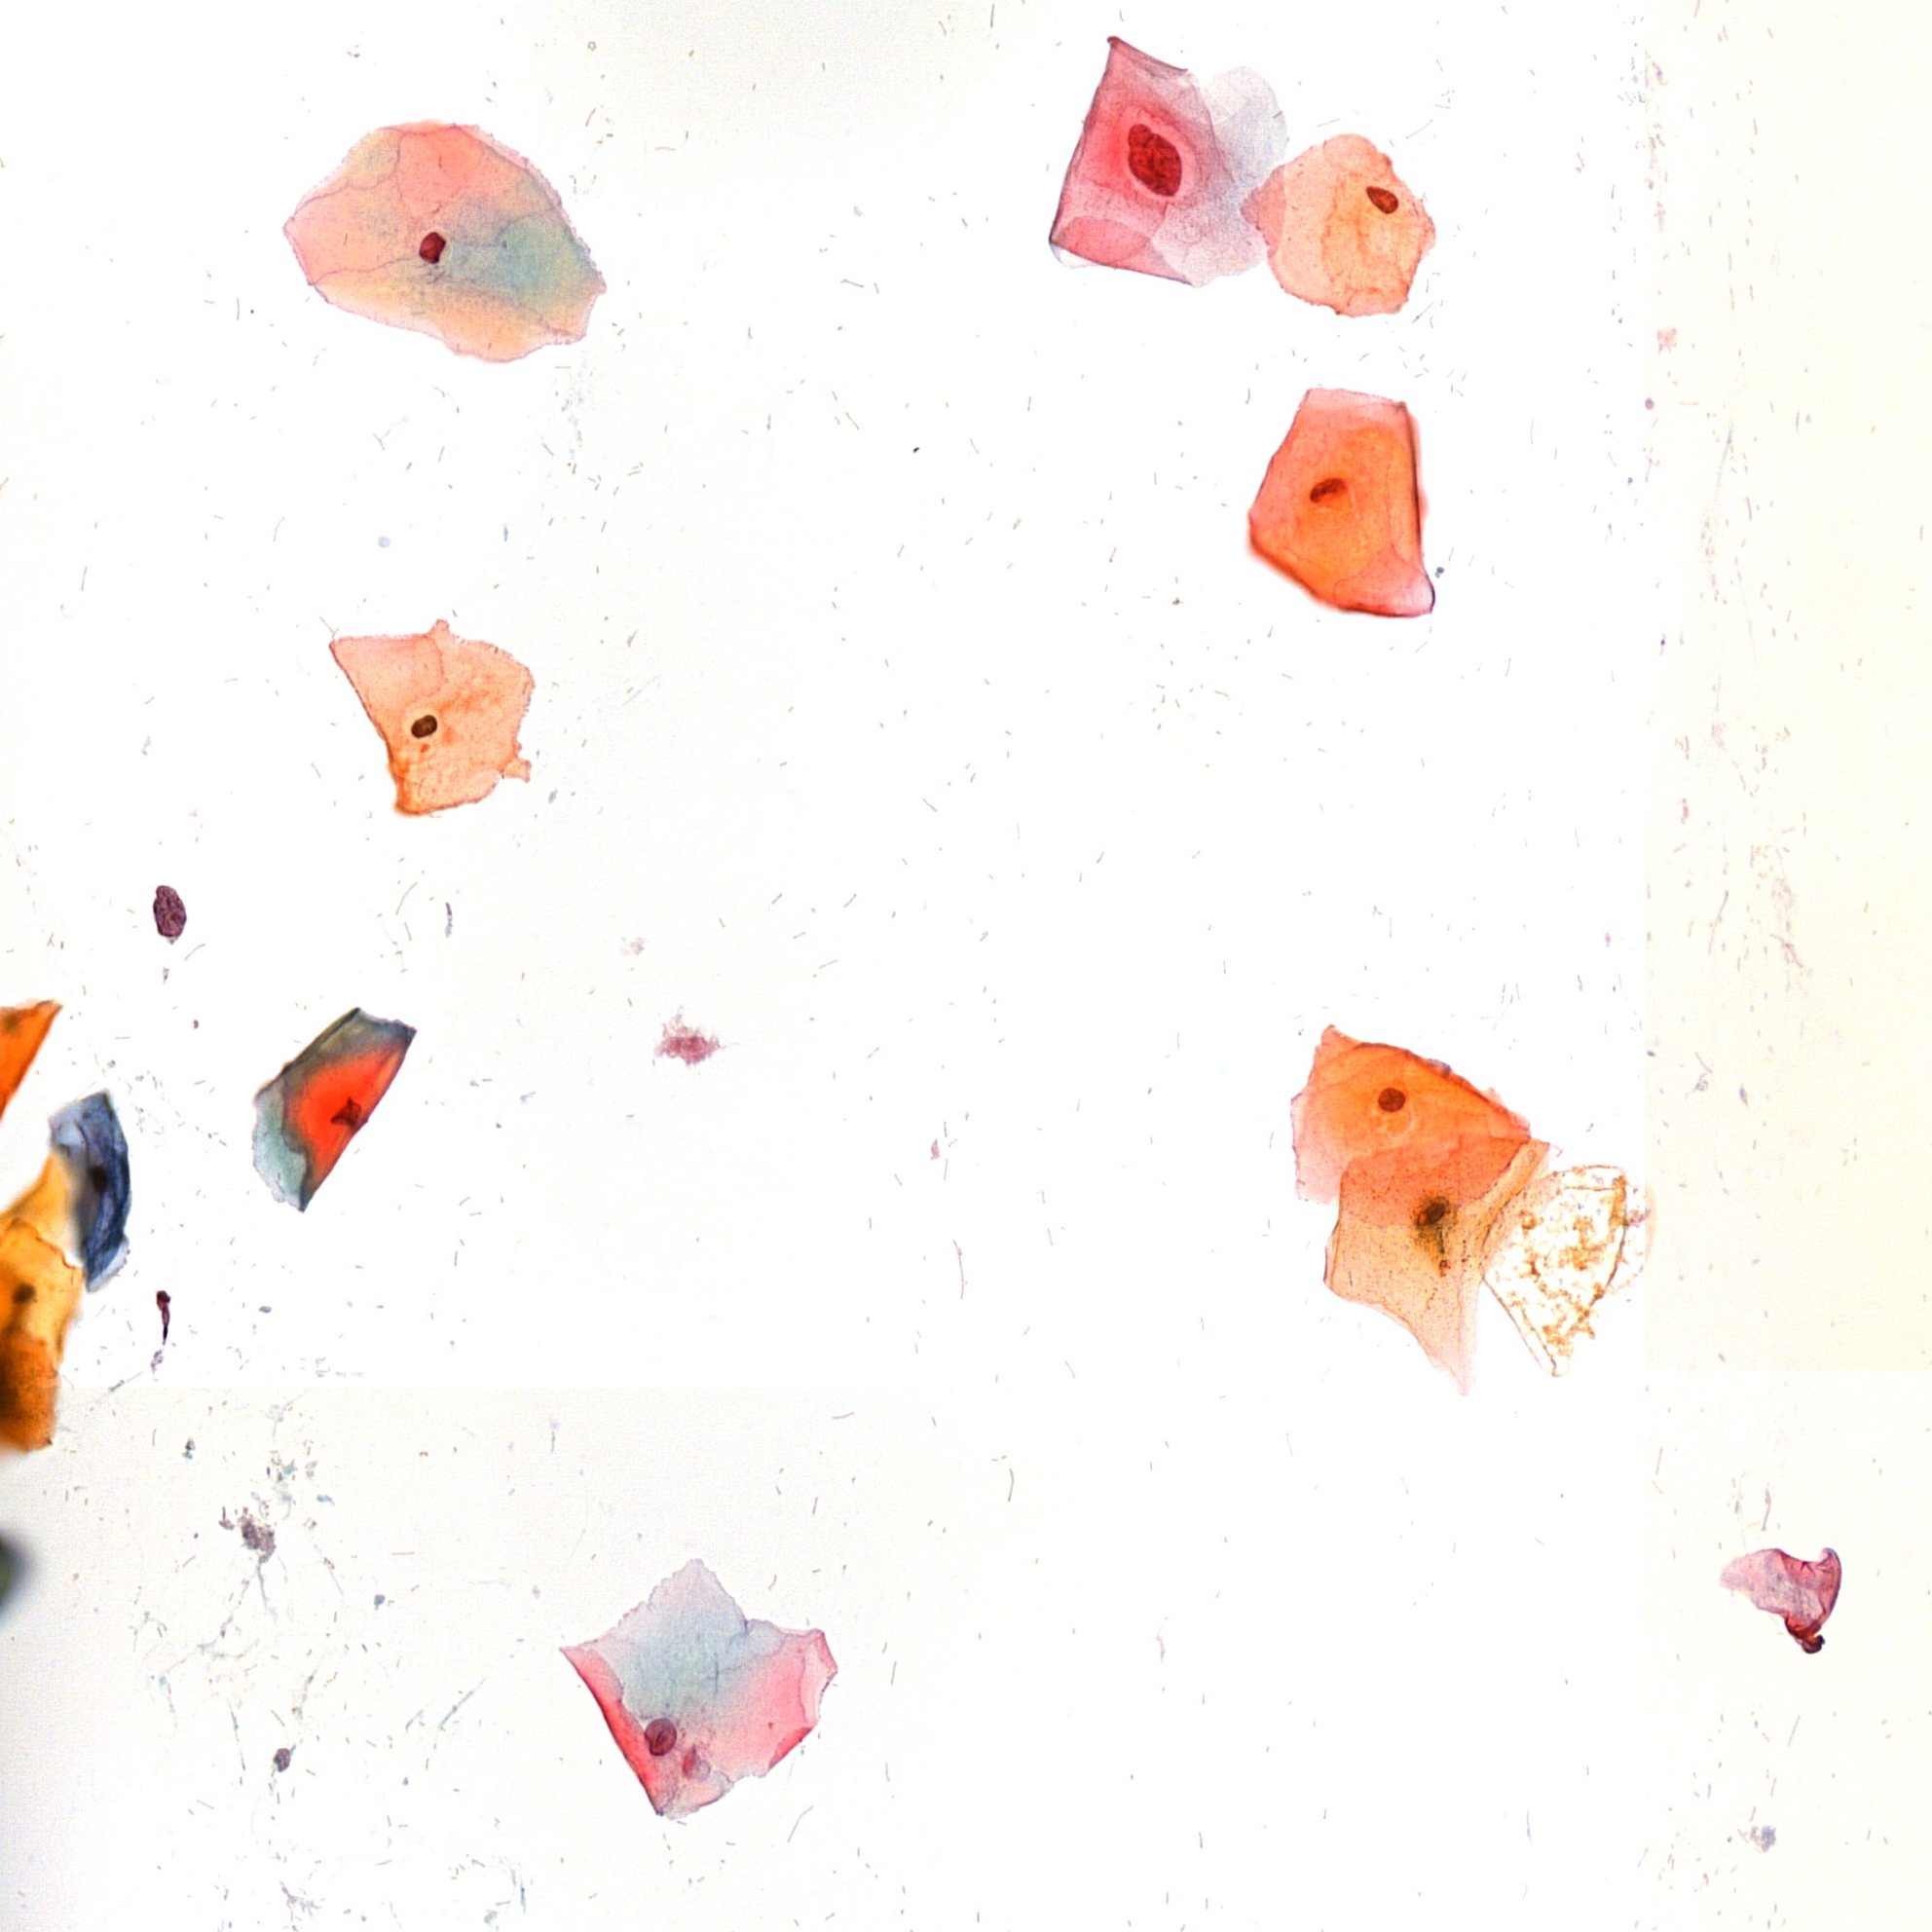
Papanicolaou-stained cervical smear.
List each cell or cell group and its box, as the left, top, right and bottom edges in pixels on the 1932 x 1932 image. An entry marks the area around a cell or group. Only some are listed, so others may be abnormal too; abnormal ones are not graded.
Abnormal epithelial cells at left=975, top=0, right=1319, bottom=351